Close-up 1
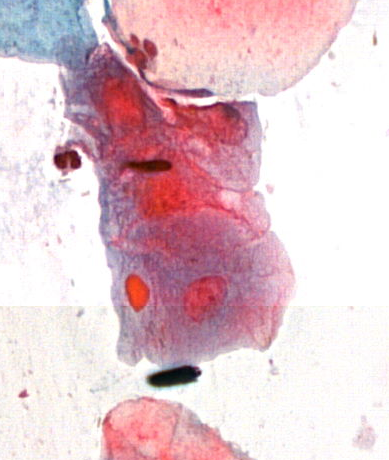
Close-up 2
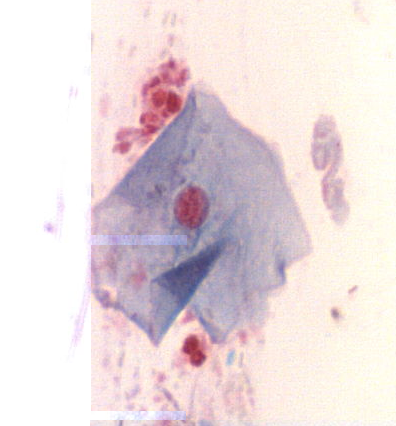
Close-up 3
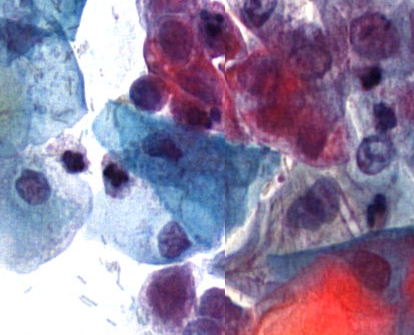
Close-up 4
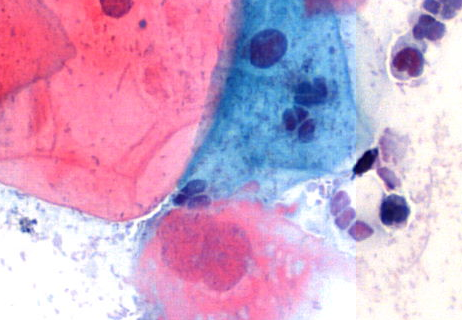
Cervical cytology (conventional smear), Papanicolaou stain.
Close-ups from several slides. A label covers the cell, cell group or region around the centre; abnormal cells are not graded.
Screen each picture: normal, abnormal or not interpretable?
Close-up 1: abnormal epithelial cells
Close-up 2: negative for intraepithelial lesion or malignancy (NILM)
Close-up 3: abnormal epithelial cells
Close-up 4: abnormal epithelial cells